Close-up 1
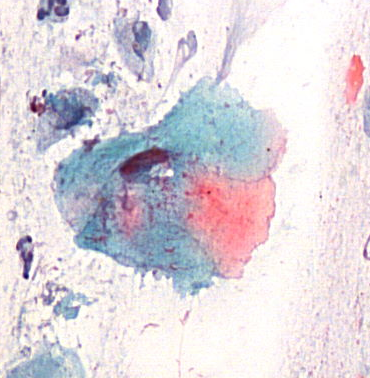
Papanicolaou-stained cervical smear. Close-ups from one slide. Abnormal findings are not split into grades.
{"screening_result": "normal cells (NILM)"}
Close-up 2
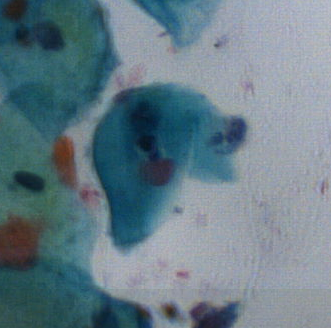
{"screening_result": "not interpretable"}
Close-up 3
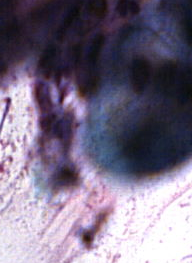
{"screening_result": "not interpretable"}
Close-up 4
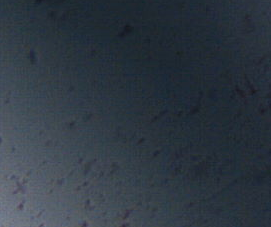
{"screening_result": "not interpretable"}
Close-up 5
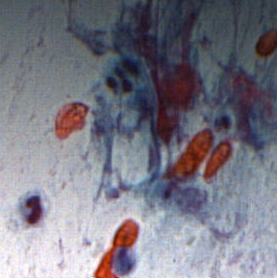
{"screening_result": "not interpretable"}
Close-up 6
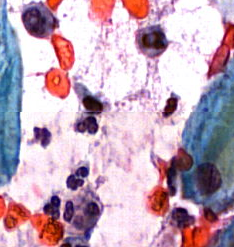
{"screening_result": "not interpretable"}